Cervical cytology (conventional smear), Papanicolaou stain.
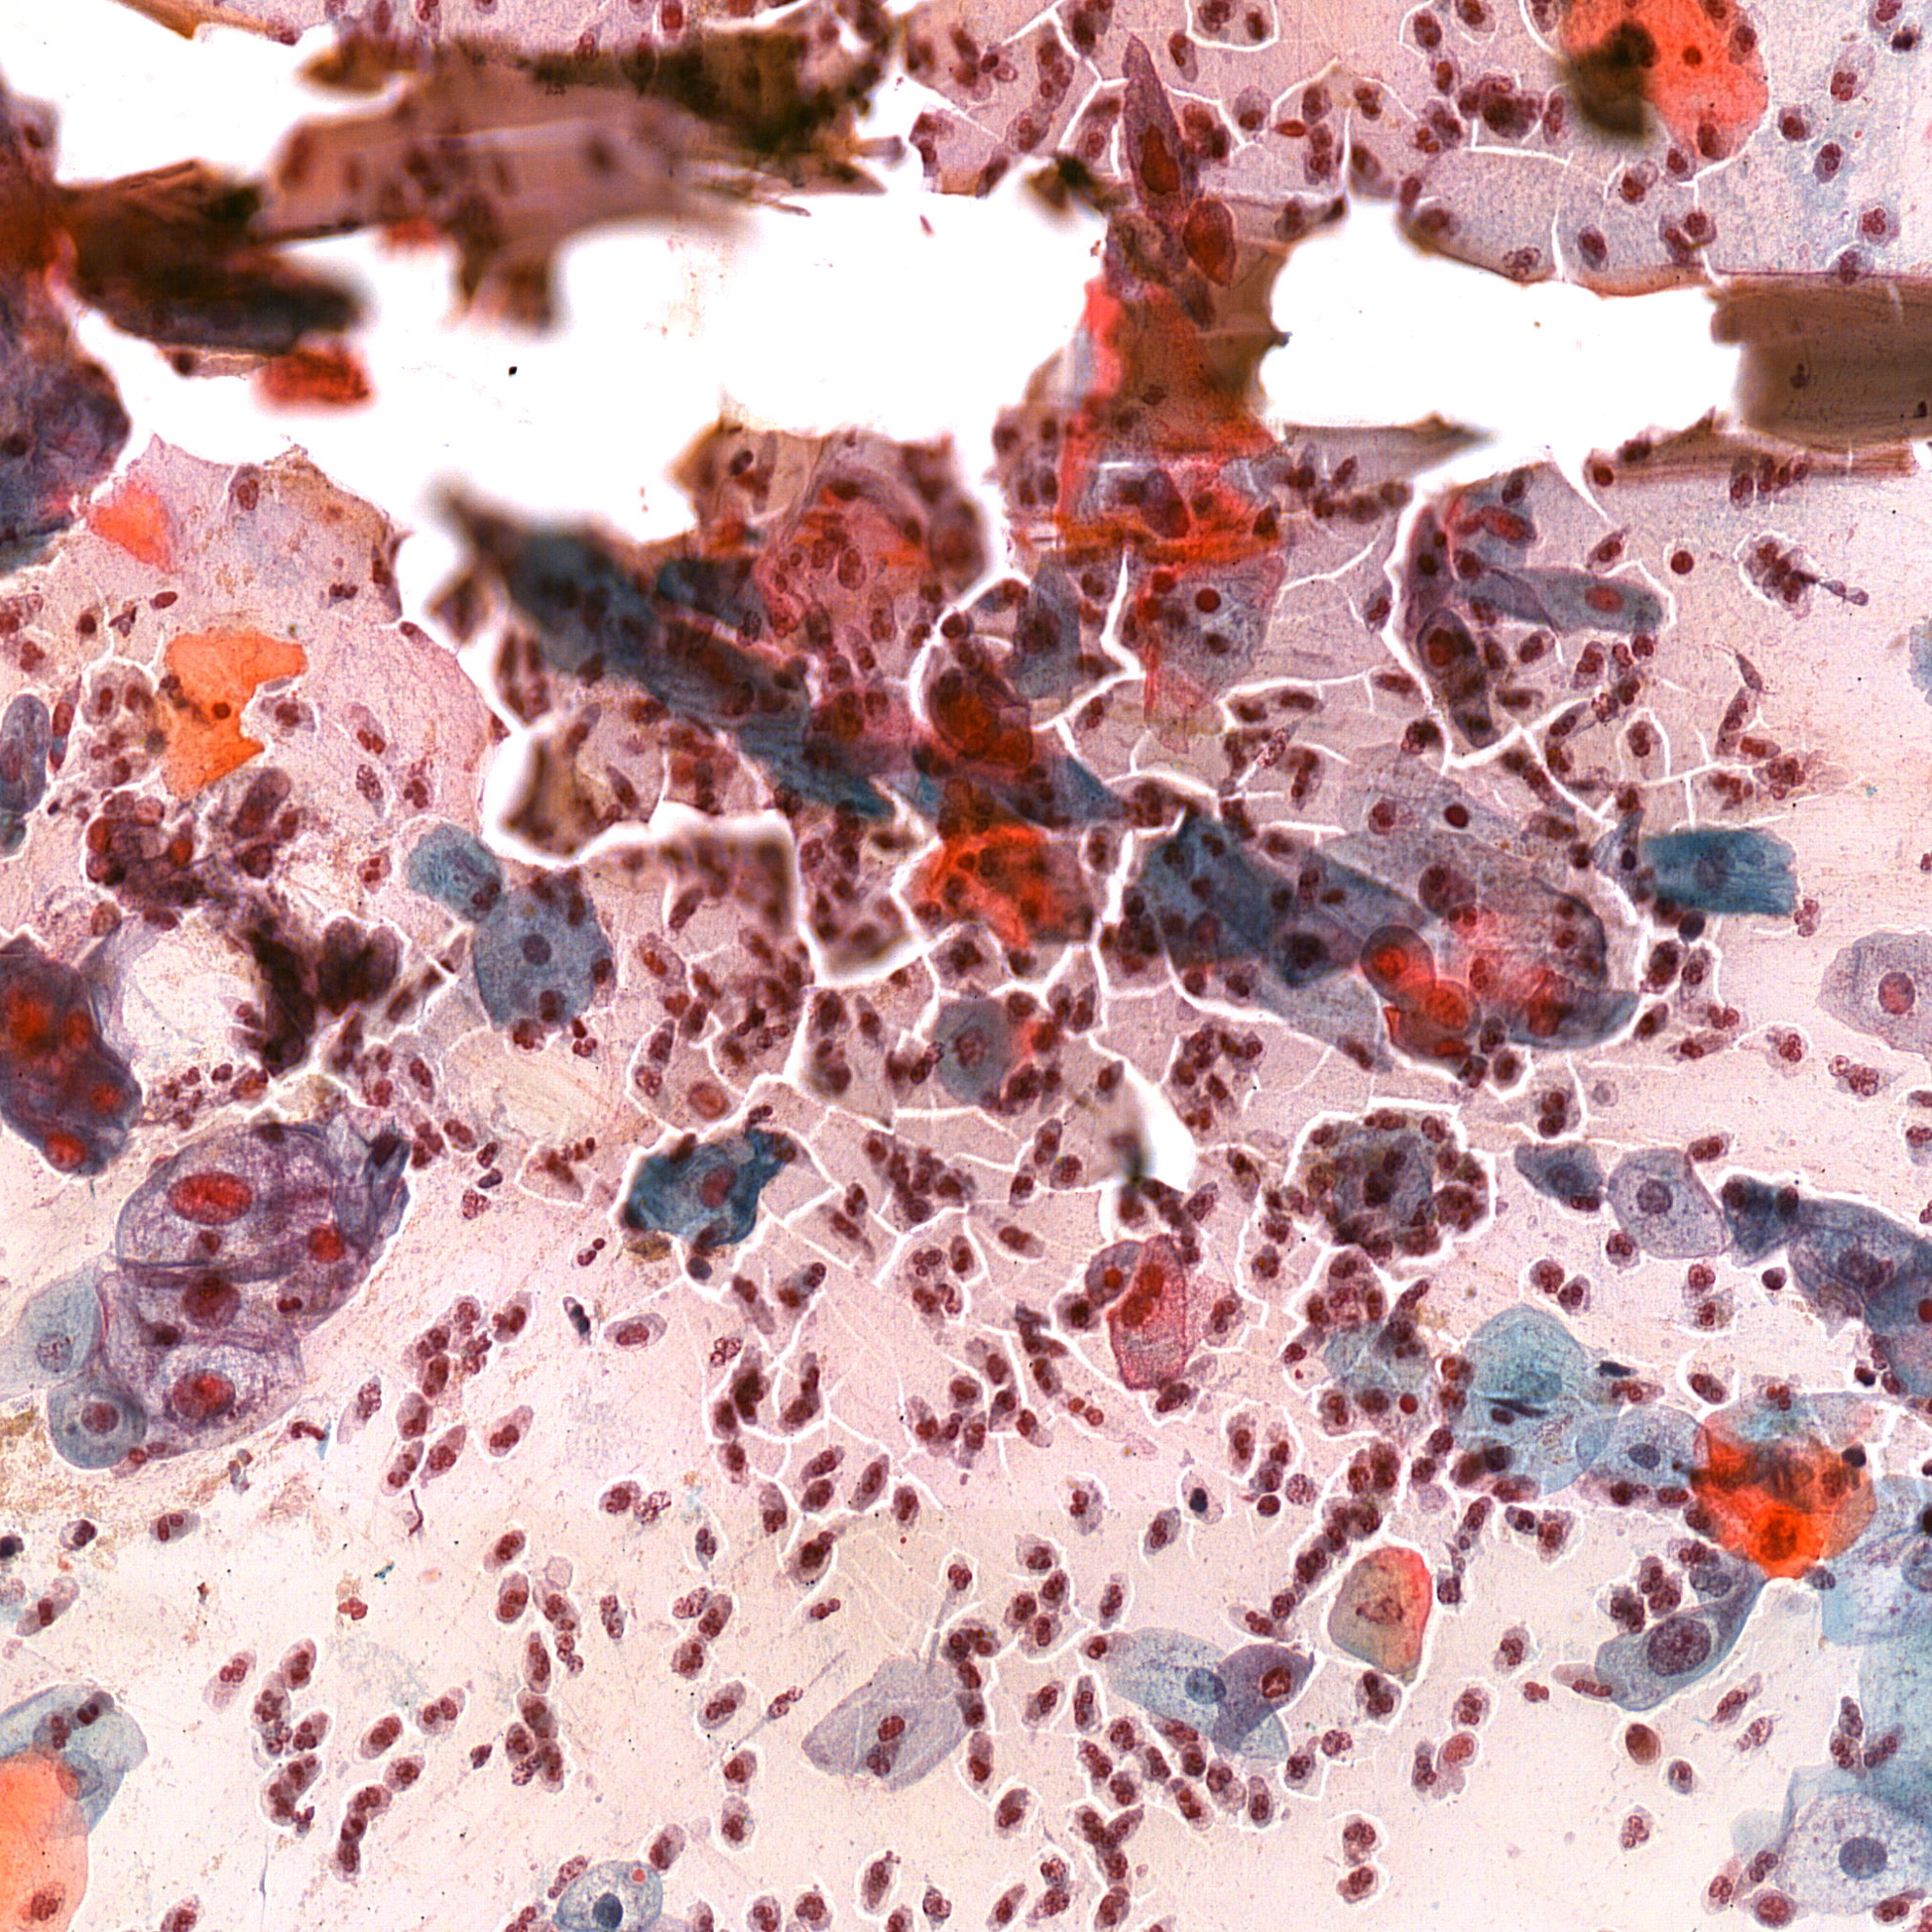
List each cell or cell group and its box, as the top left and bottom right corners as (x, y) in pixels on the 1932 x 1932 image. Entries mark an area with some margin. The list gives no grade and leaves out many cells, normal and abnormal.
Epithelial cell abnormality at (1586, 1304), (1931, 1676)
Epithelial cell abnormality at (1776, 1661), (1932, 1928)